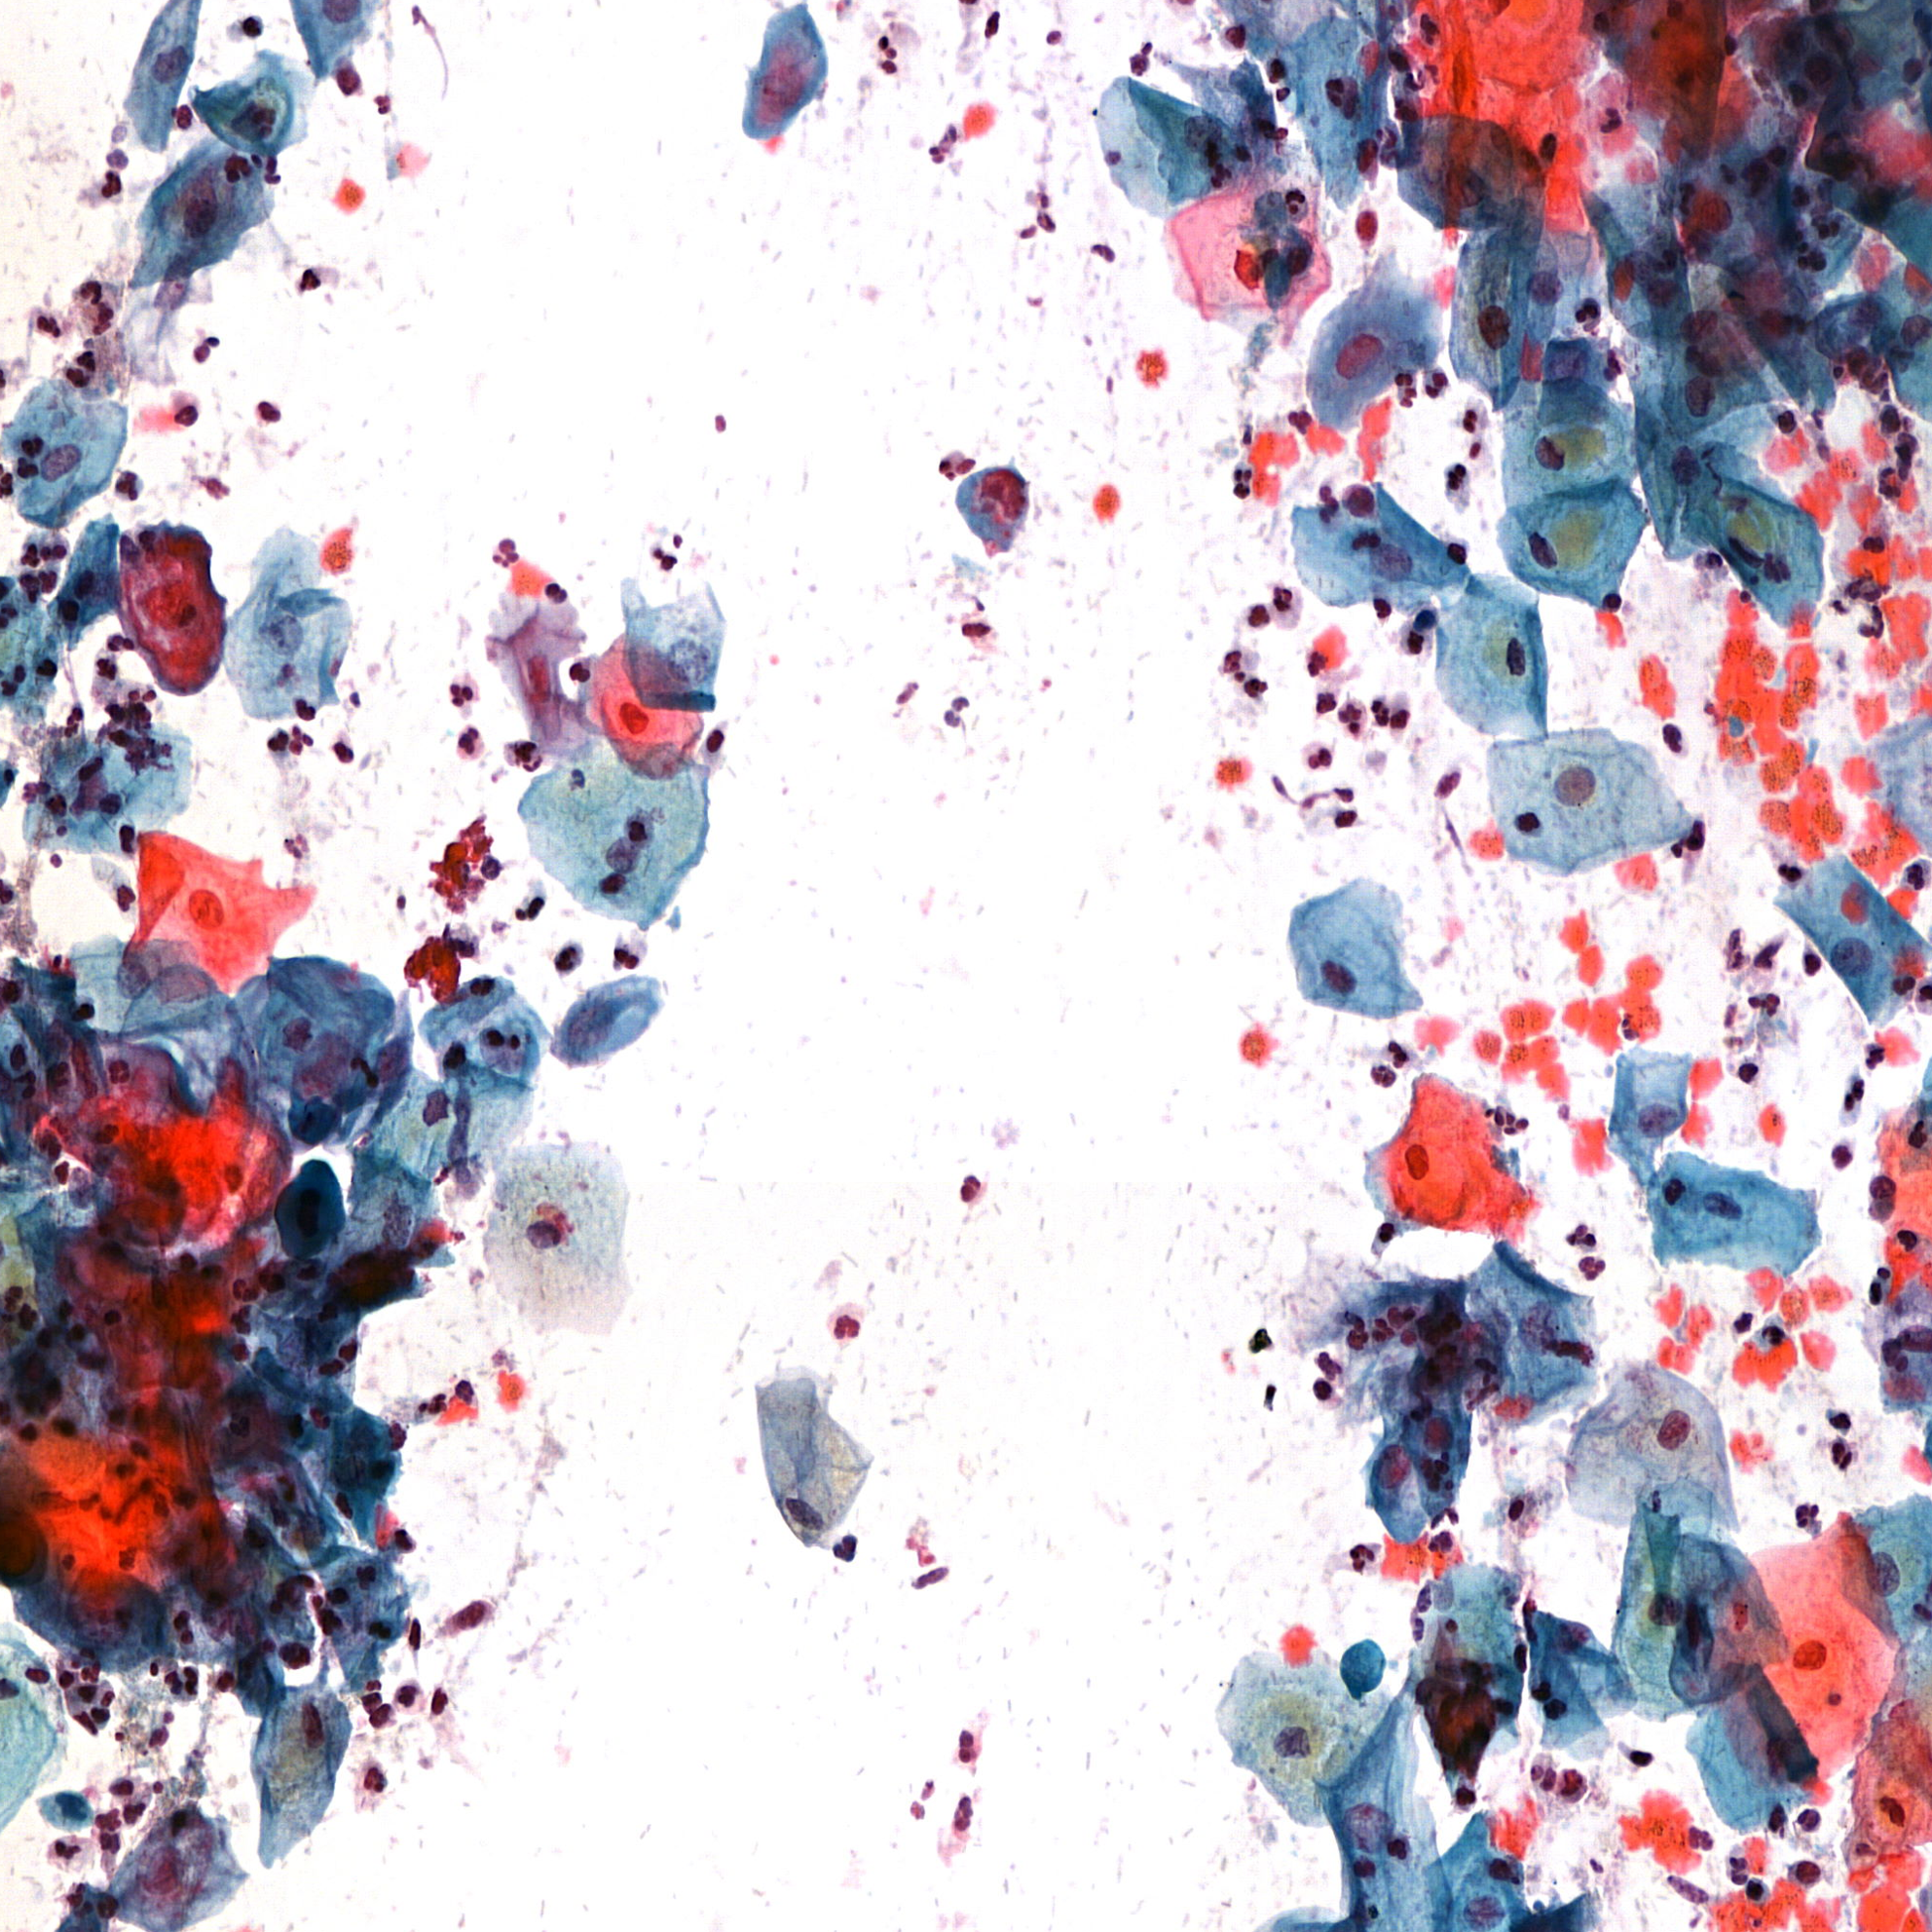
Papanicolaou-stained cervical smear.
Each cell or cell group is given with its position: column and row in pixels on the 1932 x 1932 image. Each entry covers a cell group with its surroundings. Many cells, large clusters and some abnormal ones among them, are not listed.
Normal cells (NILM): column 215, row 190; column 1204, row 201; column 1374, row 353; column 30, row 646; column 621, row 766; column 120, row 785; column 1859, row 934; column 1352, row 951; column 559, row 1235; column 811, row 1460; column 1885, row 1581; column 302, row 1766